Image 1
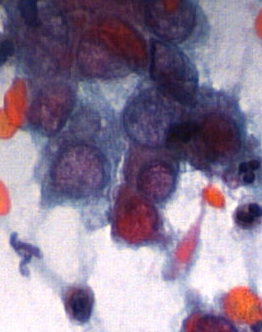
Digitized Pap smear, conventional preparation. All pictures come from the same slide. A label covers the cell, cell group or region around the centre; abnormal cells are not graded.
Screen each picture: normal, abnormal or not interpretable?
Interpretation: abnormal cells (epithelial cell abnormality).
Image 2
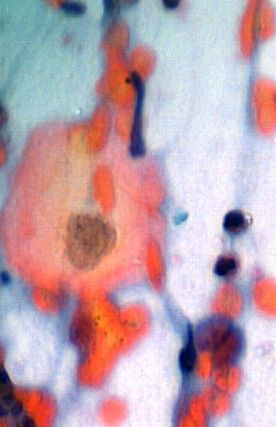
Abnormal cells (epithelial cell abnormality).
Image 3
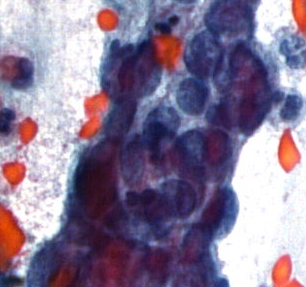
Read as abnormal cells (epithelial cell abnormality).
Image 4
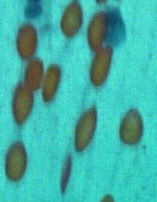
Seen here: not suitable for evaluation.